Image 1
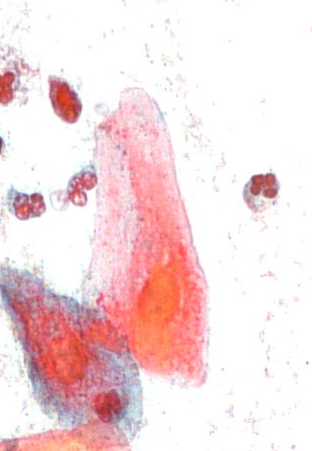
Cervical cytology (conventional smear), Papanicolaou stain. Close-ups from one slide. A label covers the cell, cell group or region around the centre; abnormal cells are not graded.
Classified as negative for intraepithelial lesion or malignancy (NILM).
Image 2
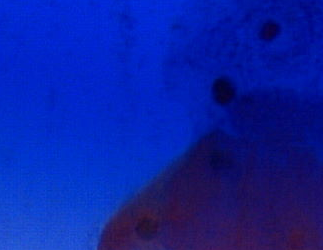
Seen here: not interpretable.
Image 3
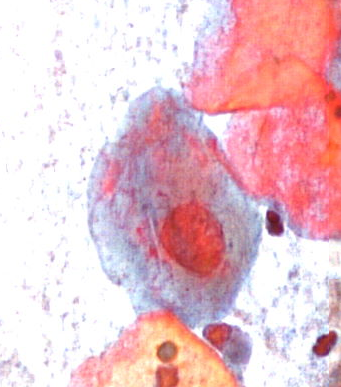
Classified as abnormal cells (epithelial cell abnormality).